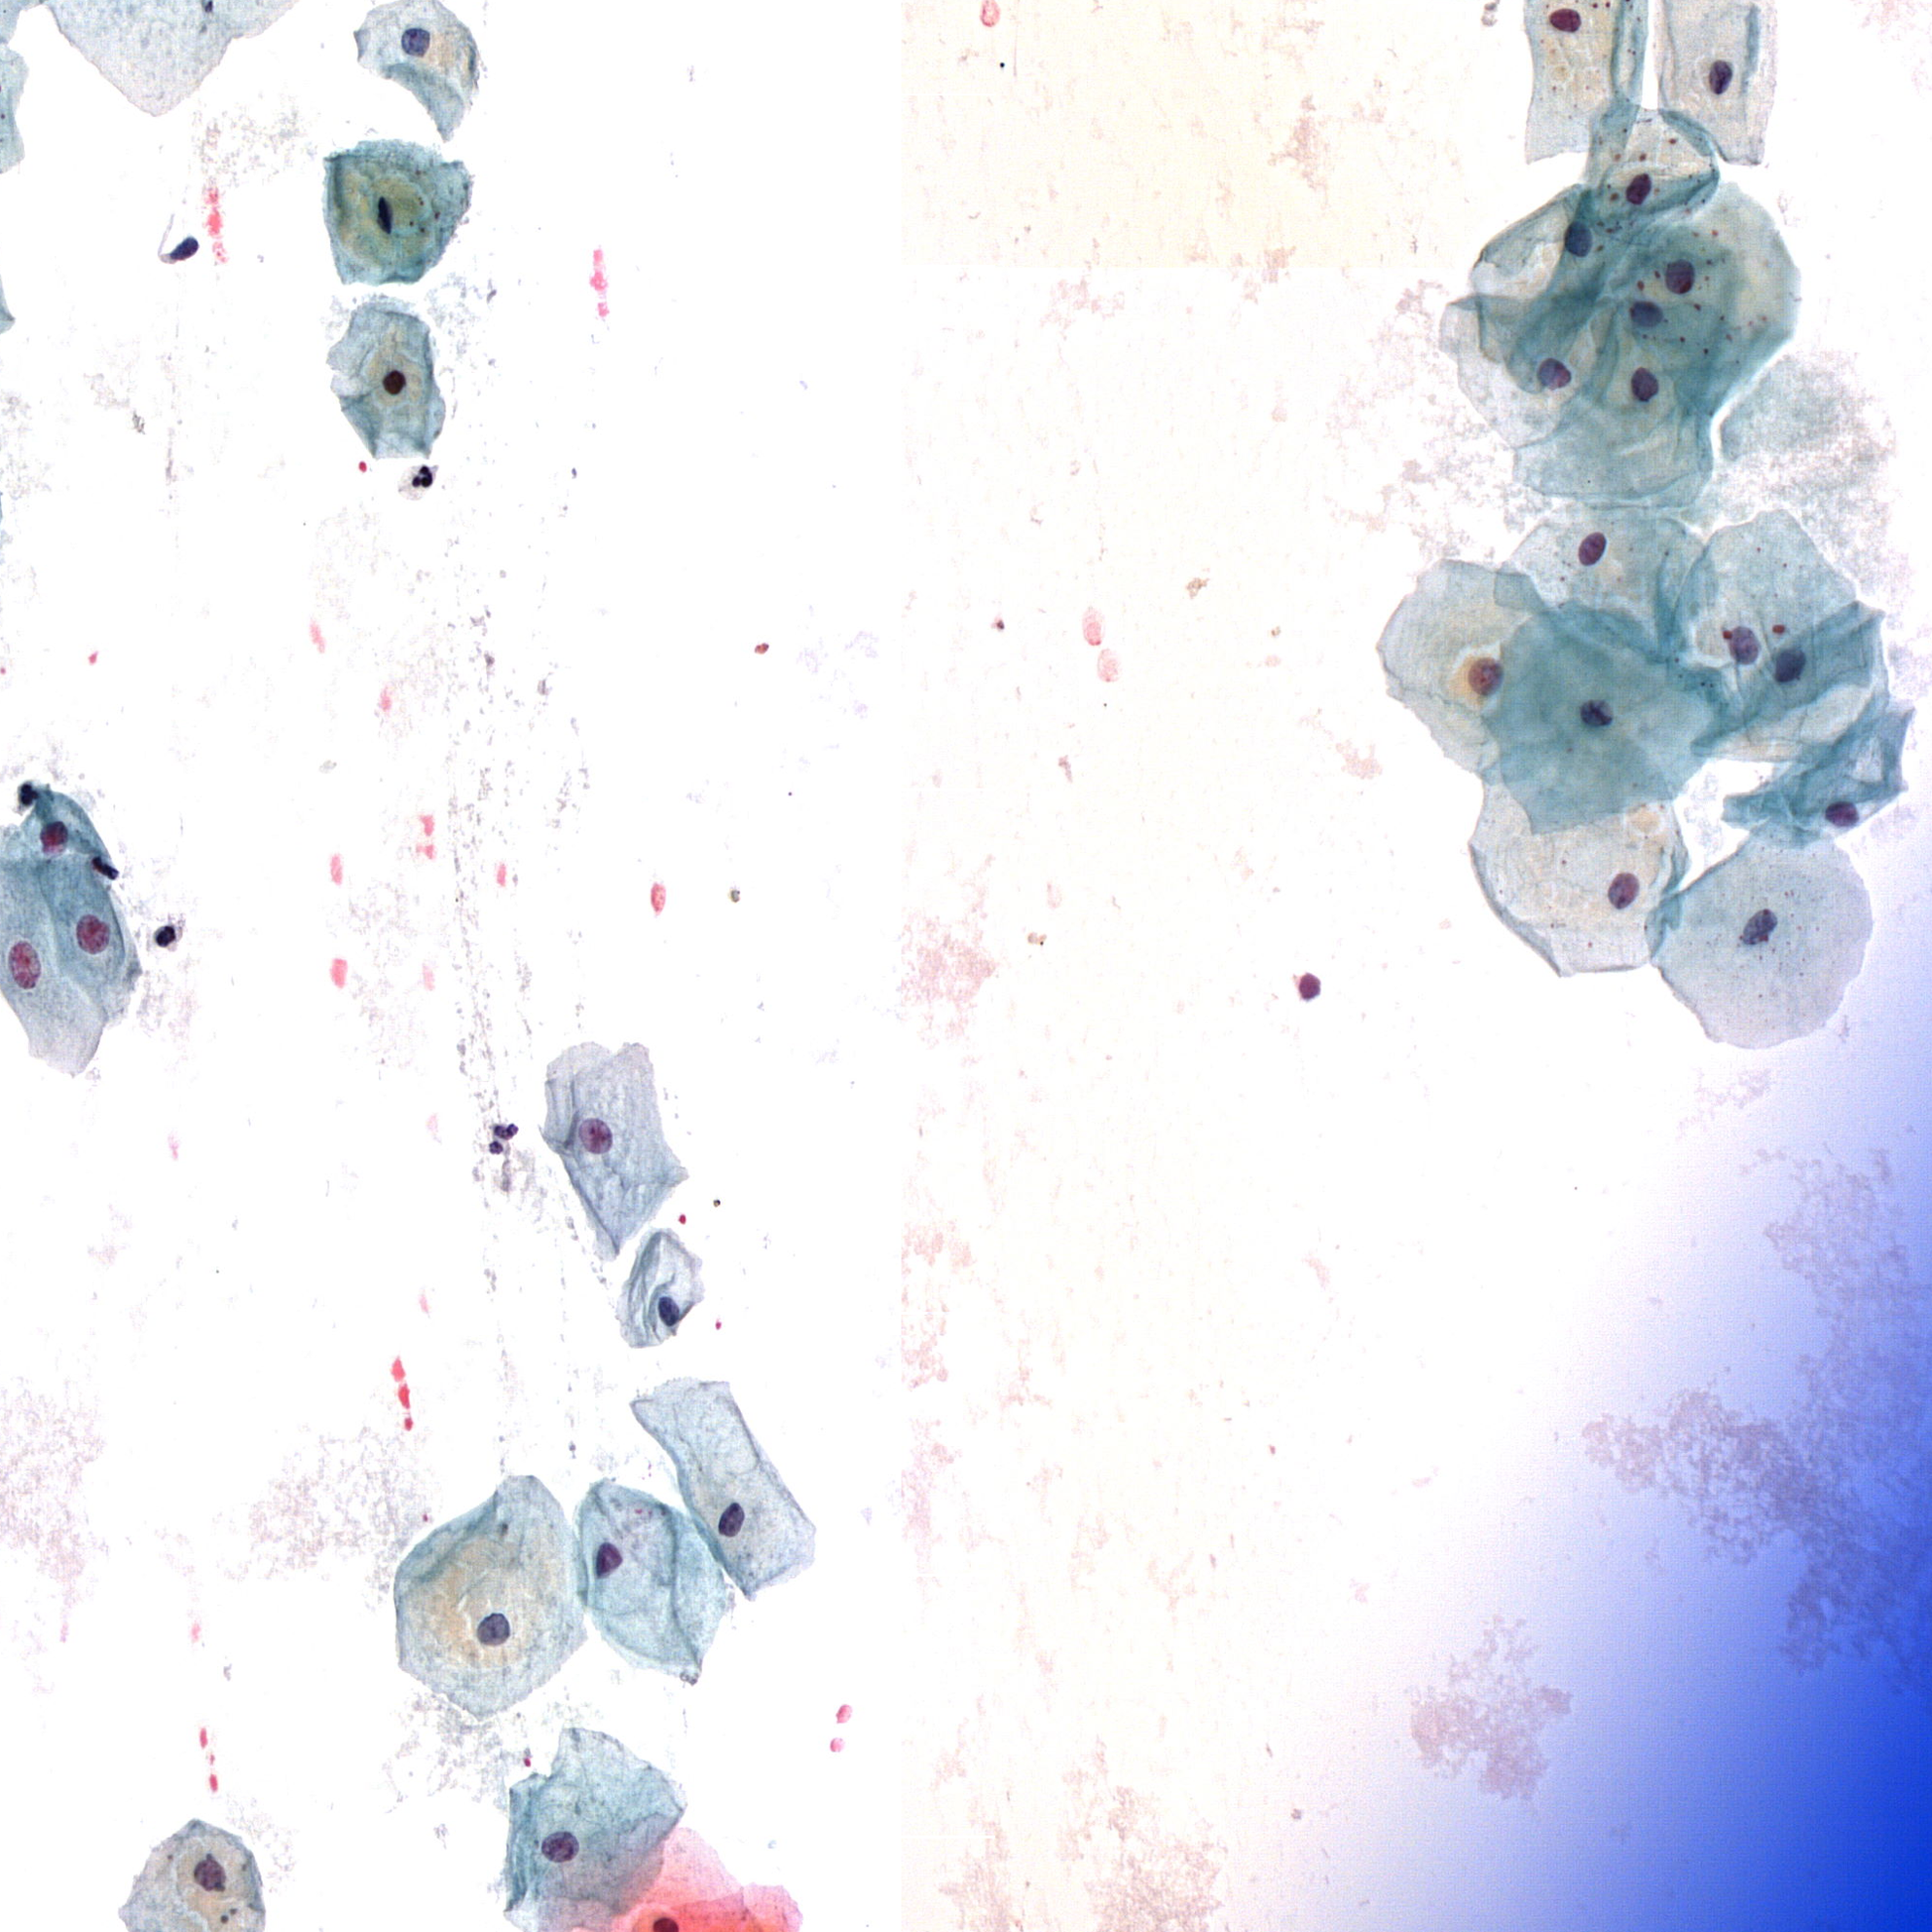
Cervical cytology (conventional smear), Papanicolaou stain.
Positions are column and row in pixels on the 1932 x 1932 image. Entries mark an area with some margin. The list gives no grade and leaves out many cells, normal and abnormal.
1. Normal cells (NILM): column 397, row 212
2. Normal cells (NILM): column 390, row 384
3. Abnormal cells (epithelial cell abnormality): column 66, row 928
4. Normal cells (NILM): column 612, row 1142
5. Normal cells (NILM): column 593, row 1808